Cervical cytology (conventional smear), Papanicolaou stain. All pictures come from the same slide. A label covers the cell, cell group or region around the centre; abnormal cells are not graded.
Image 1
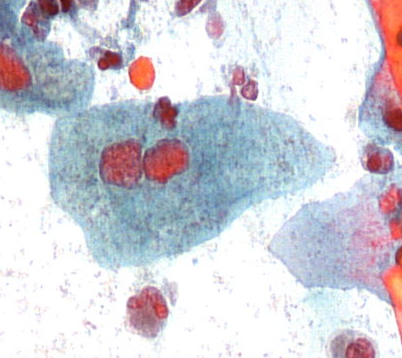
{"screening_result": "abnormal cells (epithelial cell abnormality)"}
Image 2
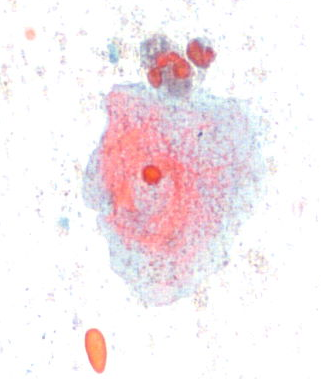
{"screening_result": "normal cells (NILM)"}
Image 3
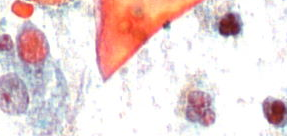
{"screening_result": "not interpretable"}
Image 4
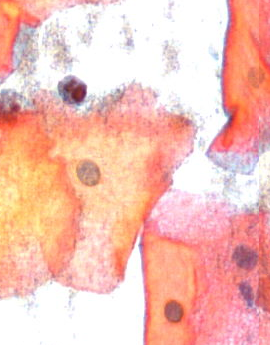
{"screening_result": "normal cells (NILM)"}
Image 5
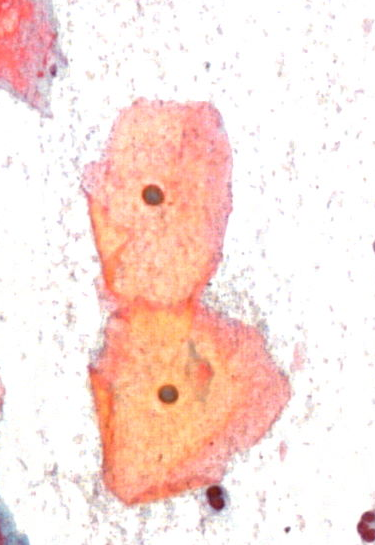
{"screening_result": "normal cells (NILM)"}
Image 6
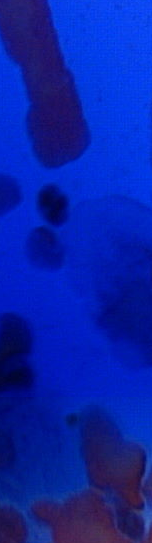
{"screening_result": "not interpretable"}